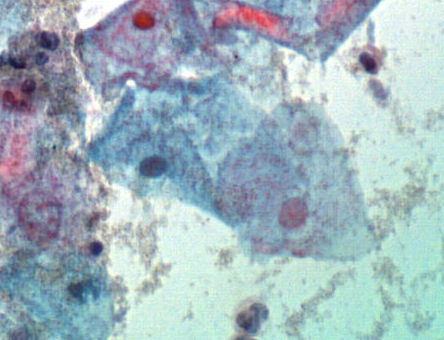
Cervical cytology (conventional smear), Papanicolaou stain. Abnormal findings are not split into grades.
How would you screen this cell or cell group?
Read as normal, NILM.